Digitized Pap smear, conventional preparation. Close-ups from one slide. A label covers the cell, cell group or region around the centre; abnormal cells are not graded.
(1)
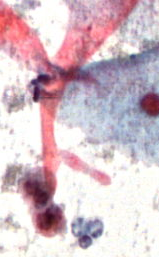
Seen here: not suitable for evaluation.
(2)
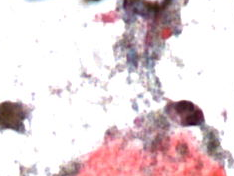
Seen here: not suitable for evaluation.